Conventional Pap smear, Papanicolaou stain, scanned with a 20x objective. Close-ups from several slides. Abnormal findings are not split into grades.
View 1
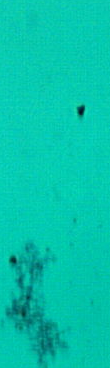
Not suitable for evaluation.
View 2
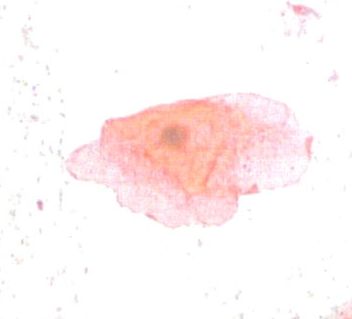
Read as not suitable for evaluation.
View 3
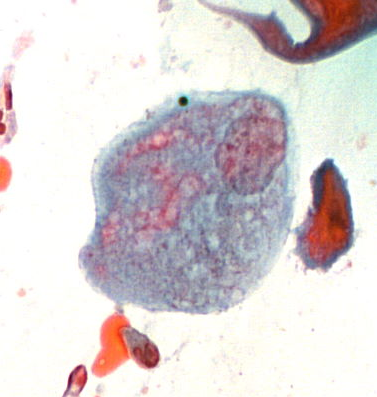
Read as epithelial cell abnormality.